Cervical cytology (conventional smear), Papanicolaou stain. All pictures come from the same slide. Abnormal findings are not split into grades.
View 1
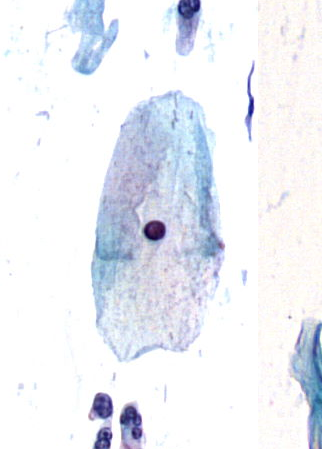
Screening result: negative for intraepithelial lesion or malignancy (NILM)
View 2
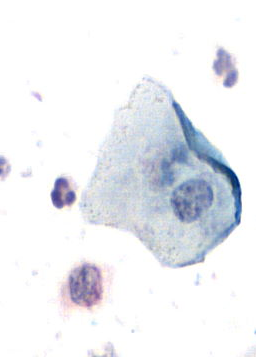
Screening result: negative for intraepithelial lesion or malignancy (NILM)